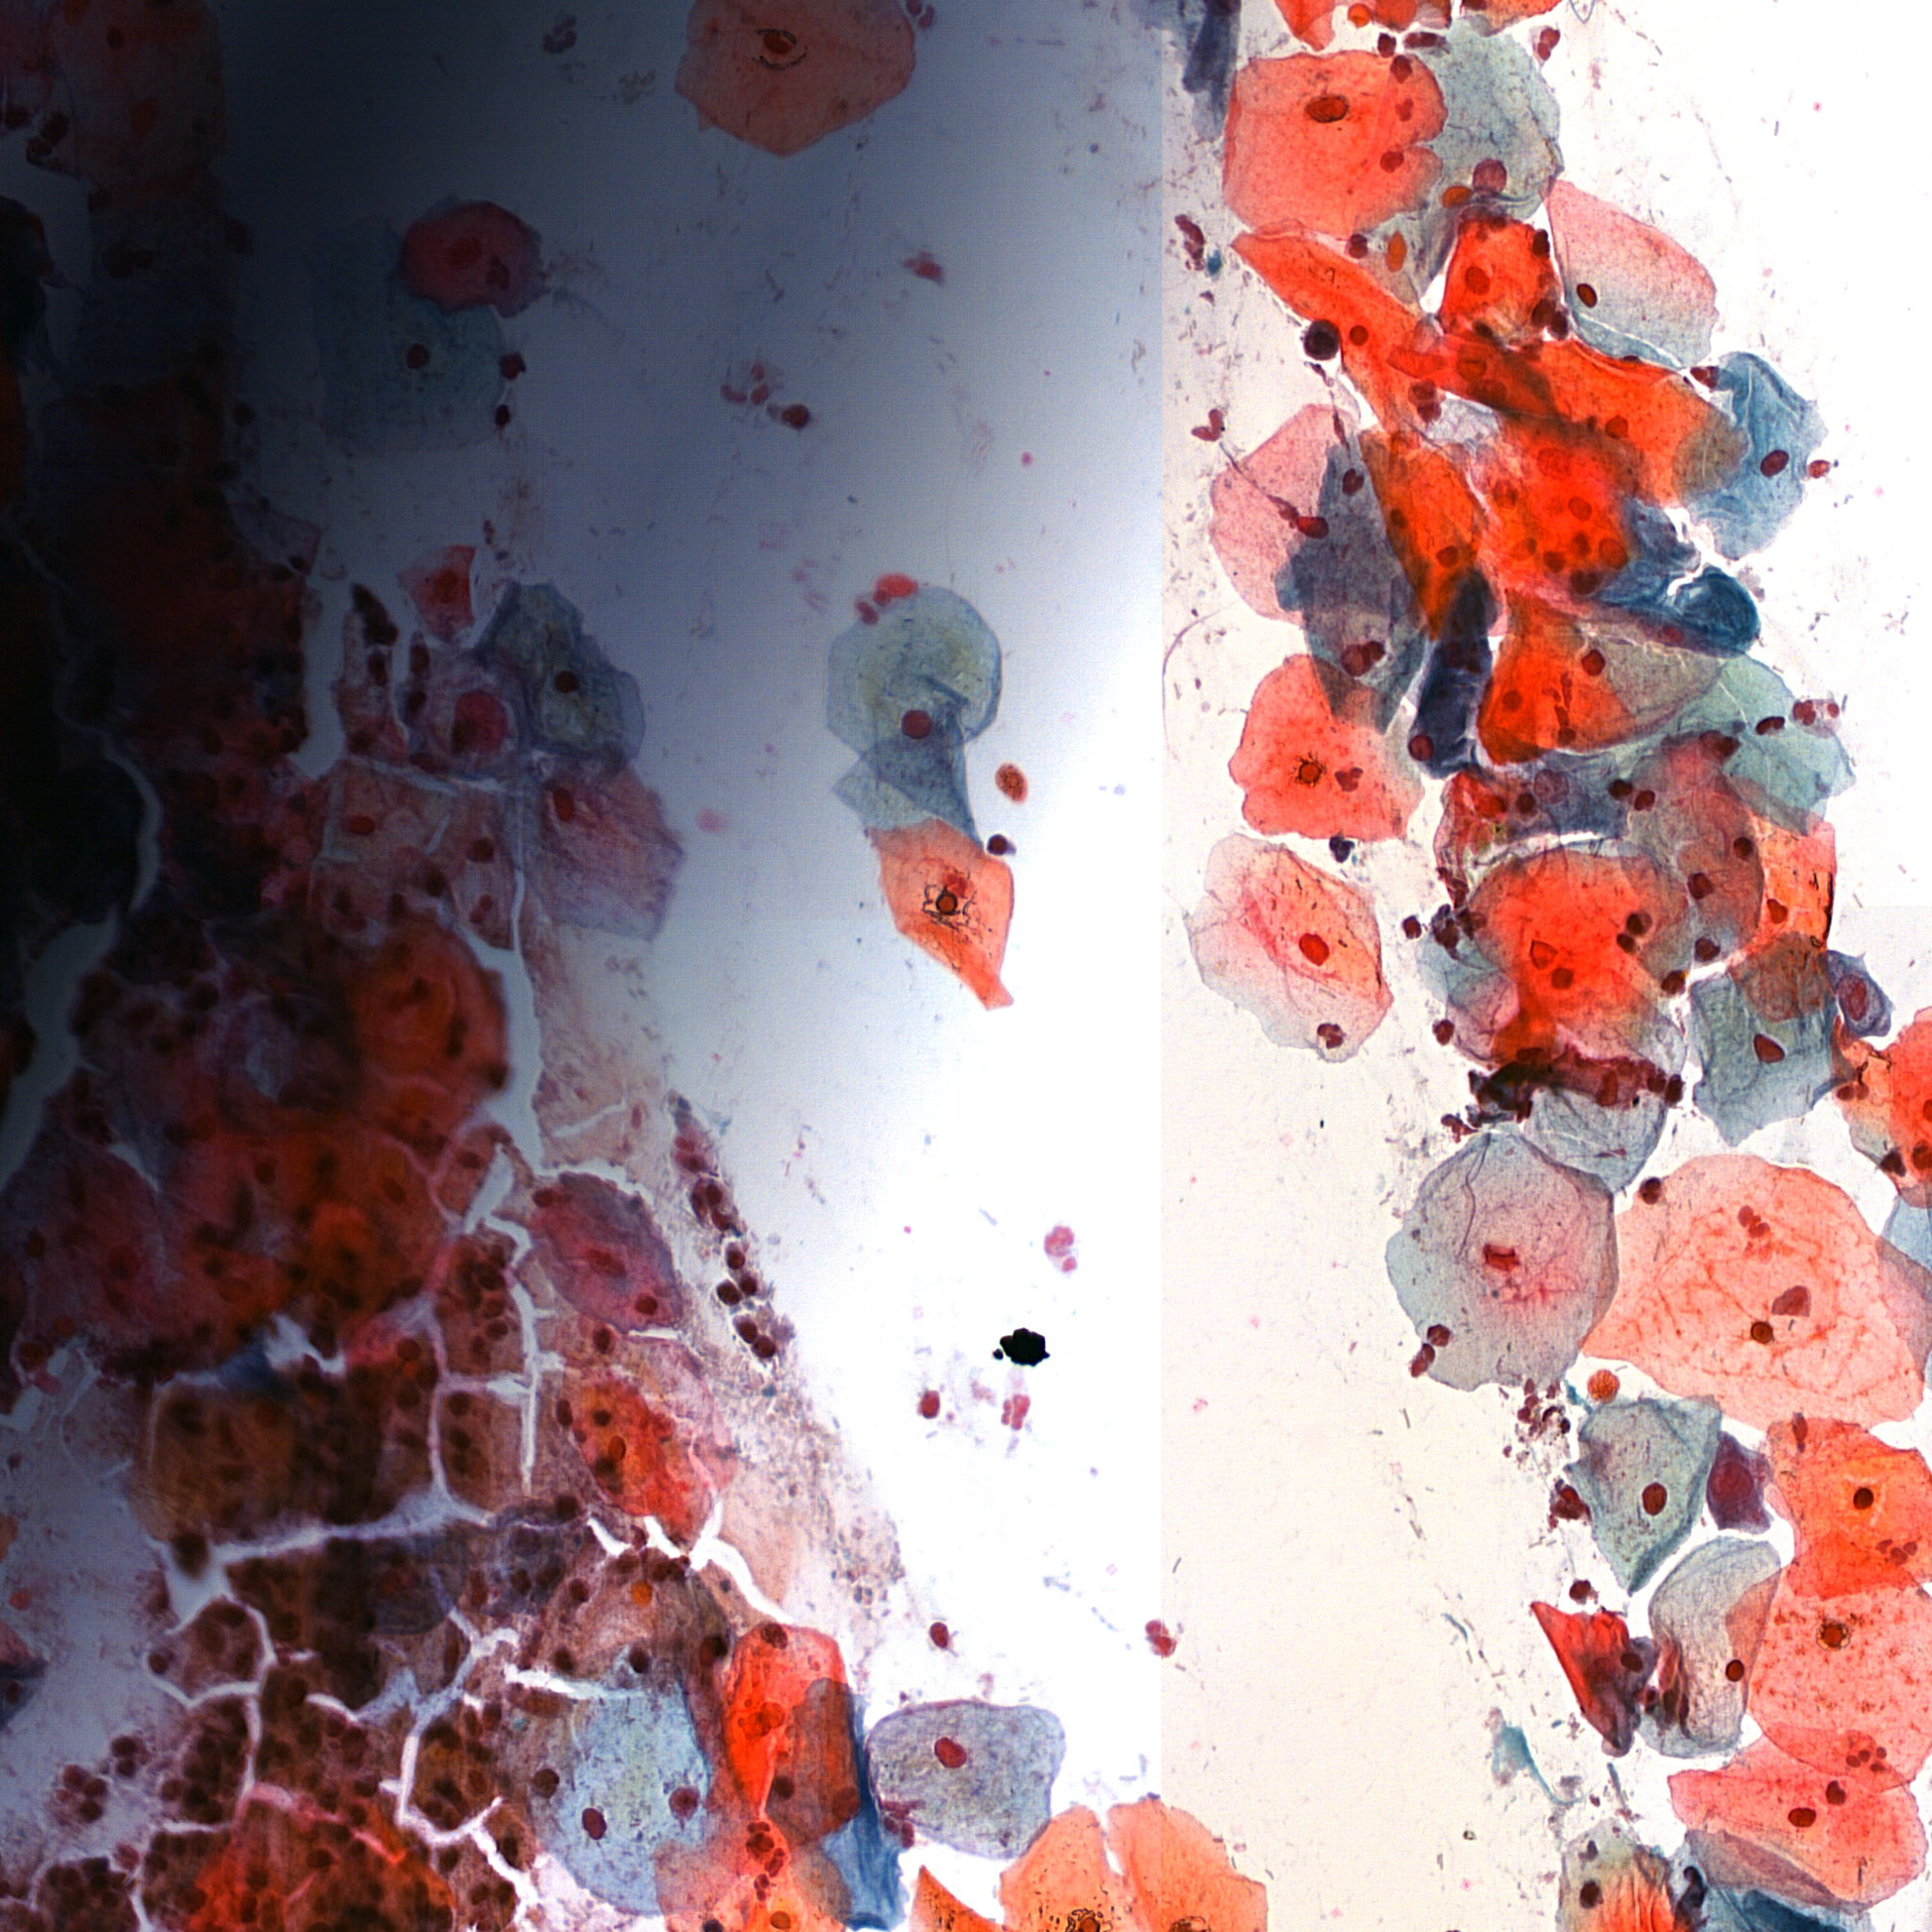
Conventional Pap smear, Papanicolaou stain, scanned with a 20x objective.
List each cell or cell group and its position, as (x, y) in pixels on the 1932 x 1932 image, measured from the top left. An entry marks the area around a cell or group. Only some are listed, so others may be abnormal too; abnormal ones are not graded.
Epithelial cell abnormality: (1662, 1481)
Normal cells (NILM): (1646, 283); (1745, 455); (1328, 576); (1505, 1262); (1756, 1891)